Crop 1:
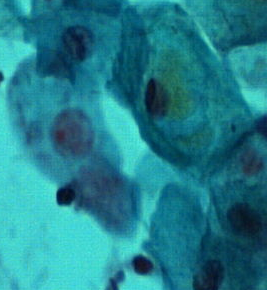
Digitized Pap smear, conventional preparation.
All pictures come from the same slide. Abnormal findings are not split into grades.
Classified as negative for intraepithelial lesion or malignancy (NILM).
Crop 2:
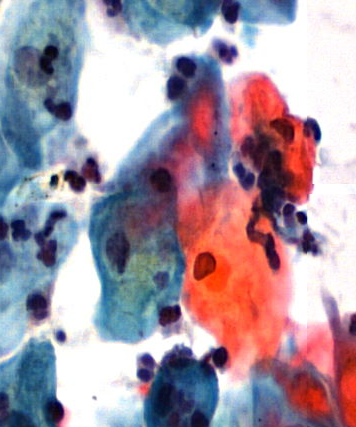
Interpretation: negative for intraepithelial lesion or malignancy (NILM).
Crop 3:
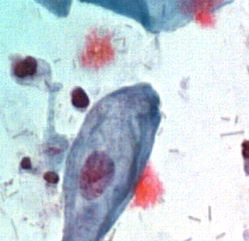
Seen here: negative for intraepithelial lesion or malignancy (NILM).
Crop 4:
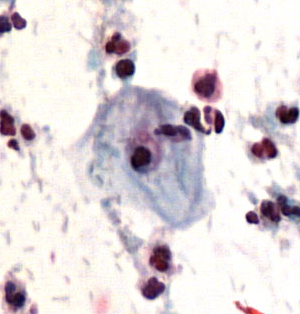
Negative for intraepithelial lesion or malignancy (NILM).